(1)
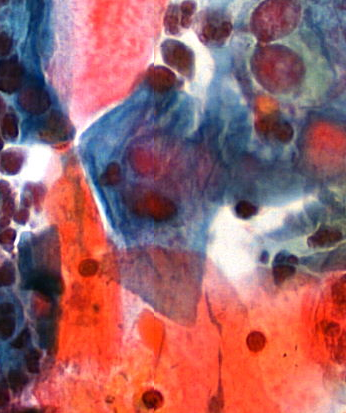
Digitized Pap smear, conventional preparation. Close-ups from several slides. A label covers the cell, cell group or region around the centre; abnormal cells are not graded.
Screening result: abnormal epithelial cells
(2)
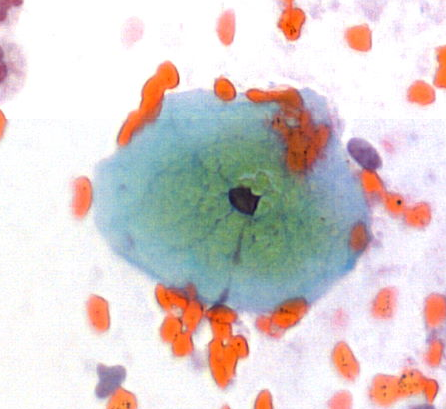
Screening result: normal cells (NILM)
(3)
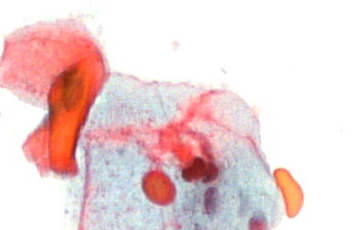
Screening result: normal cells (NILM)
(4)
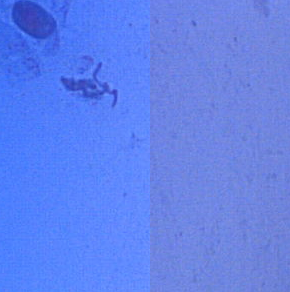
Screening result: not interpretable
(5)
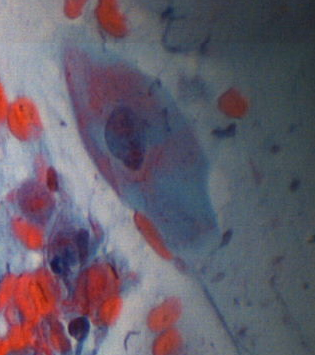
Screening result: abnormal epithelial cells